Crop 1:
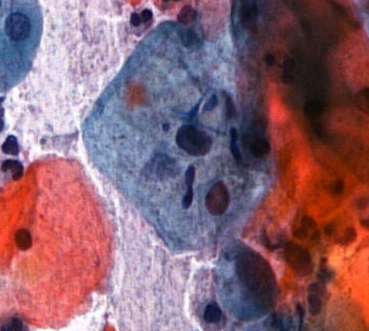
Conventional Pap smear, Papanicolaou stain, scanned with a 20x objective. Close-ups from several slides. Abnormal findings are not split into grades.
Interpretation: no epithelial abnormality (NILM).
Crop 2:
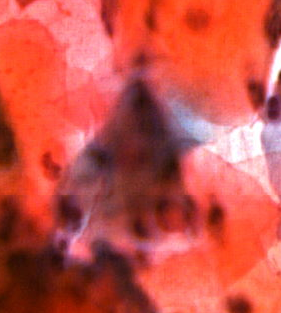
Read as not interpretable.
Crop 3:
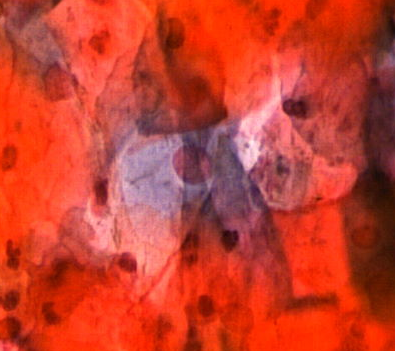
Classified as no epithelial abnormality (NILM).
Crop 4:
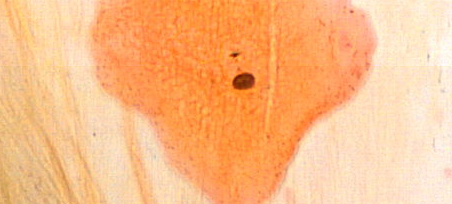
Classified as no epithelial abnormality (NILM).
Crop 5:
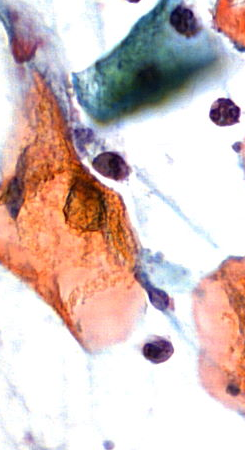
No epithelial abnormality (NILM).